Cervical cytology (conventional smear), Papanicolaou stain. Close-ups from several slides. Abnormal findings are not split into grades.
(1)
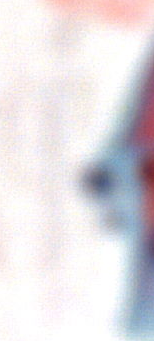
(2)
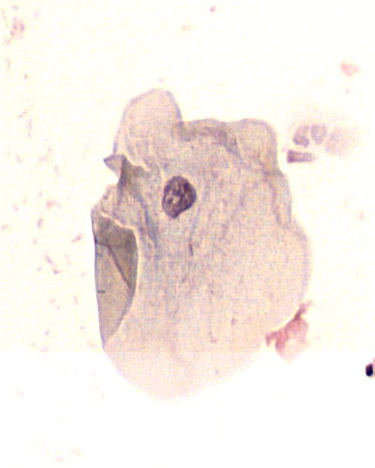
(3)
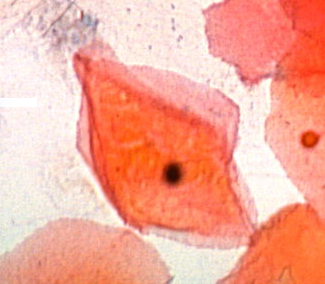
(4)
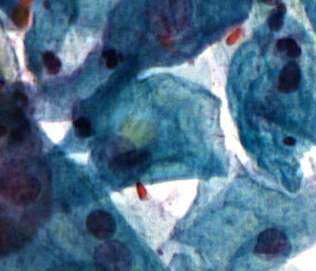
{"image_1": "not interpretable", "image_2": "normal cells (NILM)", "image_3": "normal cells (NILM)", "image_4": "normal cells (NILM)"}